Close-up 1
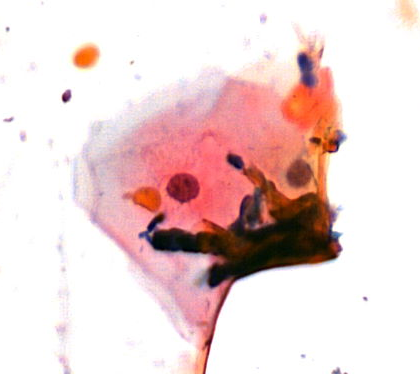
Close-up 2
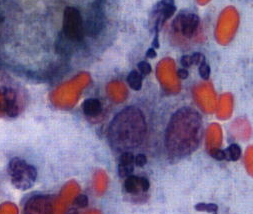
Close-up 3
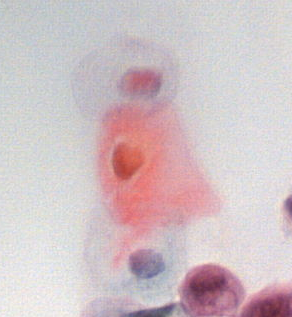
Cervical cytology (conventional smear), Papanicolaou stain.
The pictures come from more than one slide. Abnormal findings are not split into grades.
Close-up 1: negative for intraepithelial lesion or malignancy (NILM)
Close-up 2: unsuitable for assessment
Close-up 3: negative for intraepithelial lesion or malignancy (NILM)